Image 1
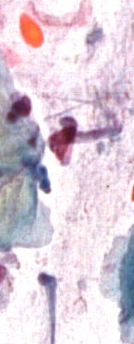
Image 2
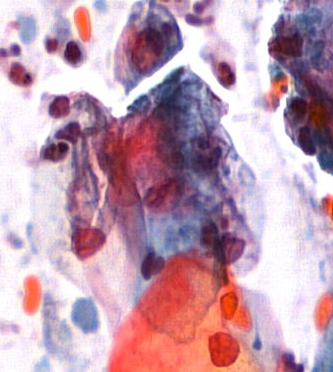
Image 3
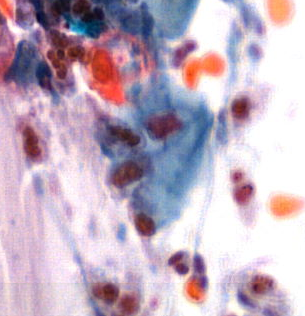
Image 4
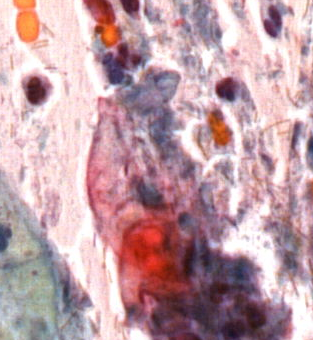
Cervical cytology (conventional smear), Papanicolaou stain.
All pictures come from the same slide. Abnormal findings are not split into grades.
Image 1: unsuitable for assessment
Image 2: unsuitable for assessment
Image 3: unsuitable for assessment
Image 4: unsuitable for assessment